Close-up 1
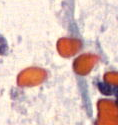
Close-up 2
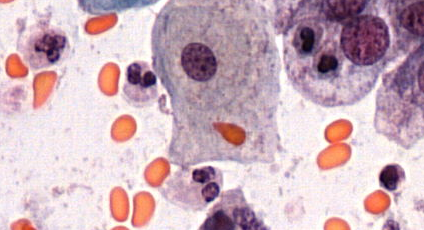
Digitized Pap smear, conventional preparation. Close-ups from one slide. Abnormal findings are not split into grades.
{"close-up_1": "not interpretable", "close-up_2": "abnormal cells (epithelial cell abnormality)"}